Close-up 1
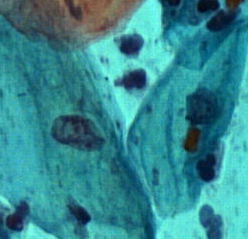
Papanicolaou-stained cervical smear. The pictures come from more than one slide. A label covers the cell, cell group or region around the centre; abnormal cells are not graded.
Seen here: abnormal cells (epithelial cell abnormality).
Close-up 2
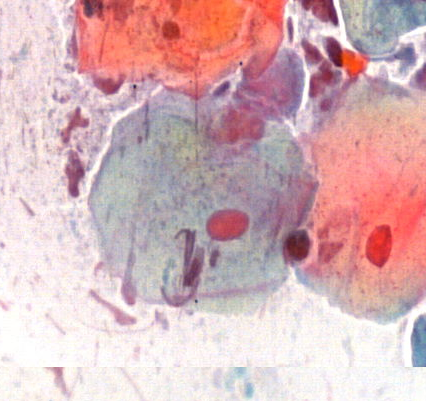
Read as normal, NILM.